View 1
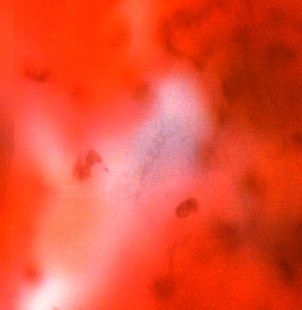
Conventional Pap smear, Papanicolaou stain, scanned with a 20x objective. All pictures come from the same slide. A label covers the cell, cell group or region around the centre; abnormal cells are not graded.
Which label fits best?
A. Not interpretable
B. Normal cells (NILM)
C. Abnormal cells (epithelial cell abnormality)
A. Not interpretable
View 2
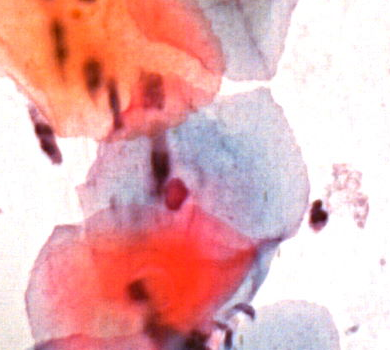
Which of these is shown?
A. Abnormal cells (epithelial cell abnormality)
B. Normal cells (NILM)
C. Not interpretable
B. Normal cells (NILM)